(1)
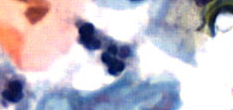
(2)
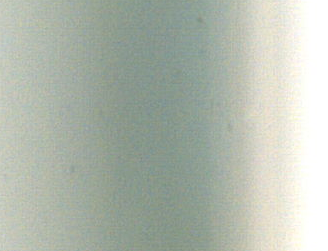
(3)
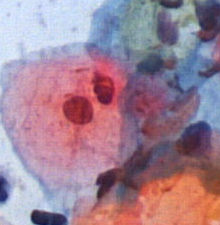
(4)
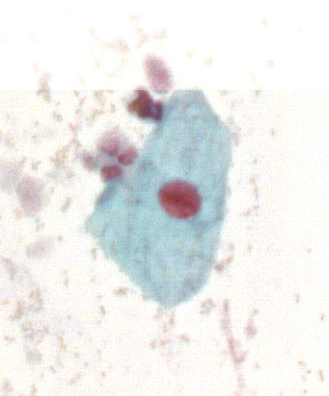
Conventional Pap smear, Papanicolaou stain, scanned with a 20x objective.
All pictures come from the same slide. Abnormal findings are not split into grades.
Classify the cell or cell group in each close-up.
Image 1: normal, NILM
Image 2: not suitable for evaluation
Image 3: normal, NILM
Image 4: normal, NILM